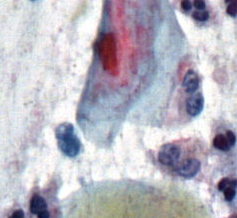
Conventional Pap smear, Papanicolaou stain, scanned with a 20x objective.
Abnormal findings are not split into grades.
Classified as unsuitable for assessment.